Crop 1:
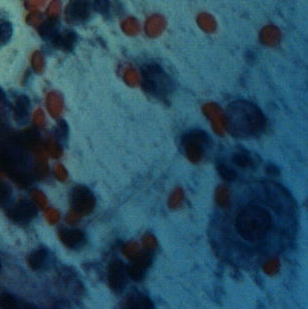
Papanicolaou-stained cervical smear.
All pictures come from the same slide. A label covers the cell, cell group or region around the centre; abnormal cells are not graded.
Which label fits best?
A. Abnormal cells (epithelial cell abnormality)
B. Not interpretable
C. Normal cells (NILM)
B. Not interpretable
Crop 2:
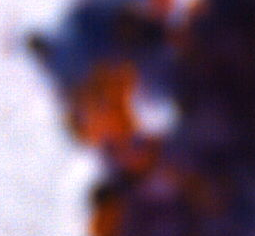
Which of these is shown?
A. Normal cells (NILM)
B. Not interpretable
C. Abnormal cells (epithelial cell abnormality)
B. Not interpretable